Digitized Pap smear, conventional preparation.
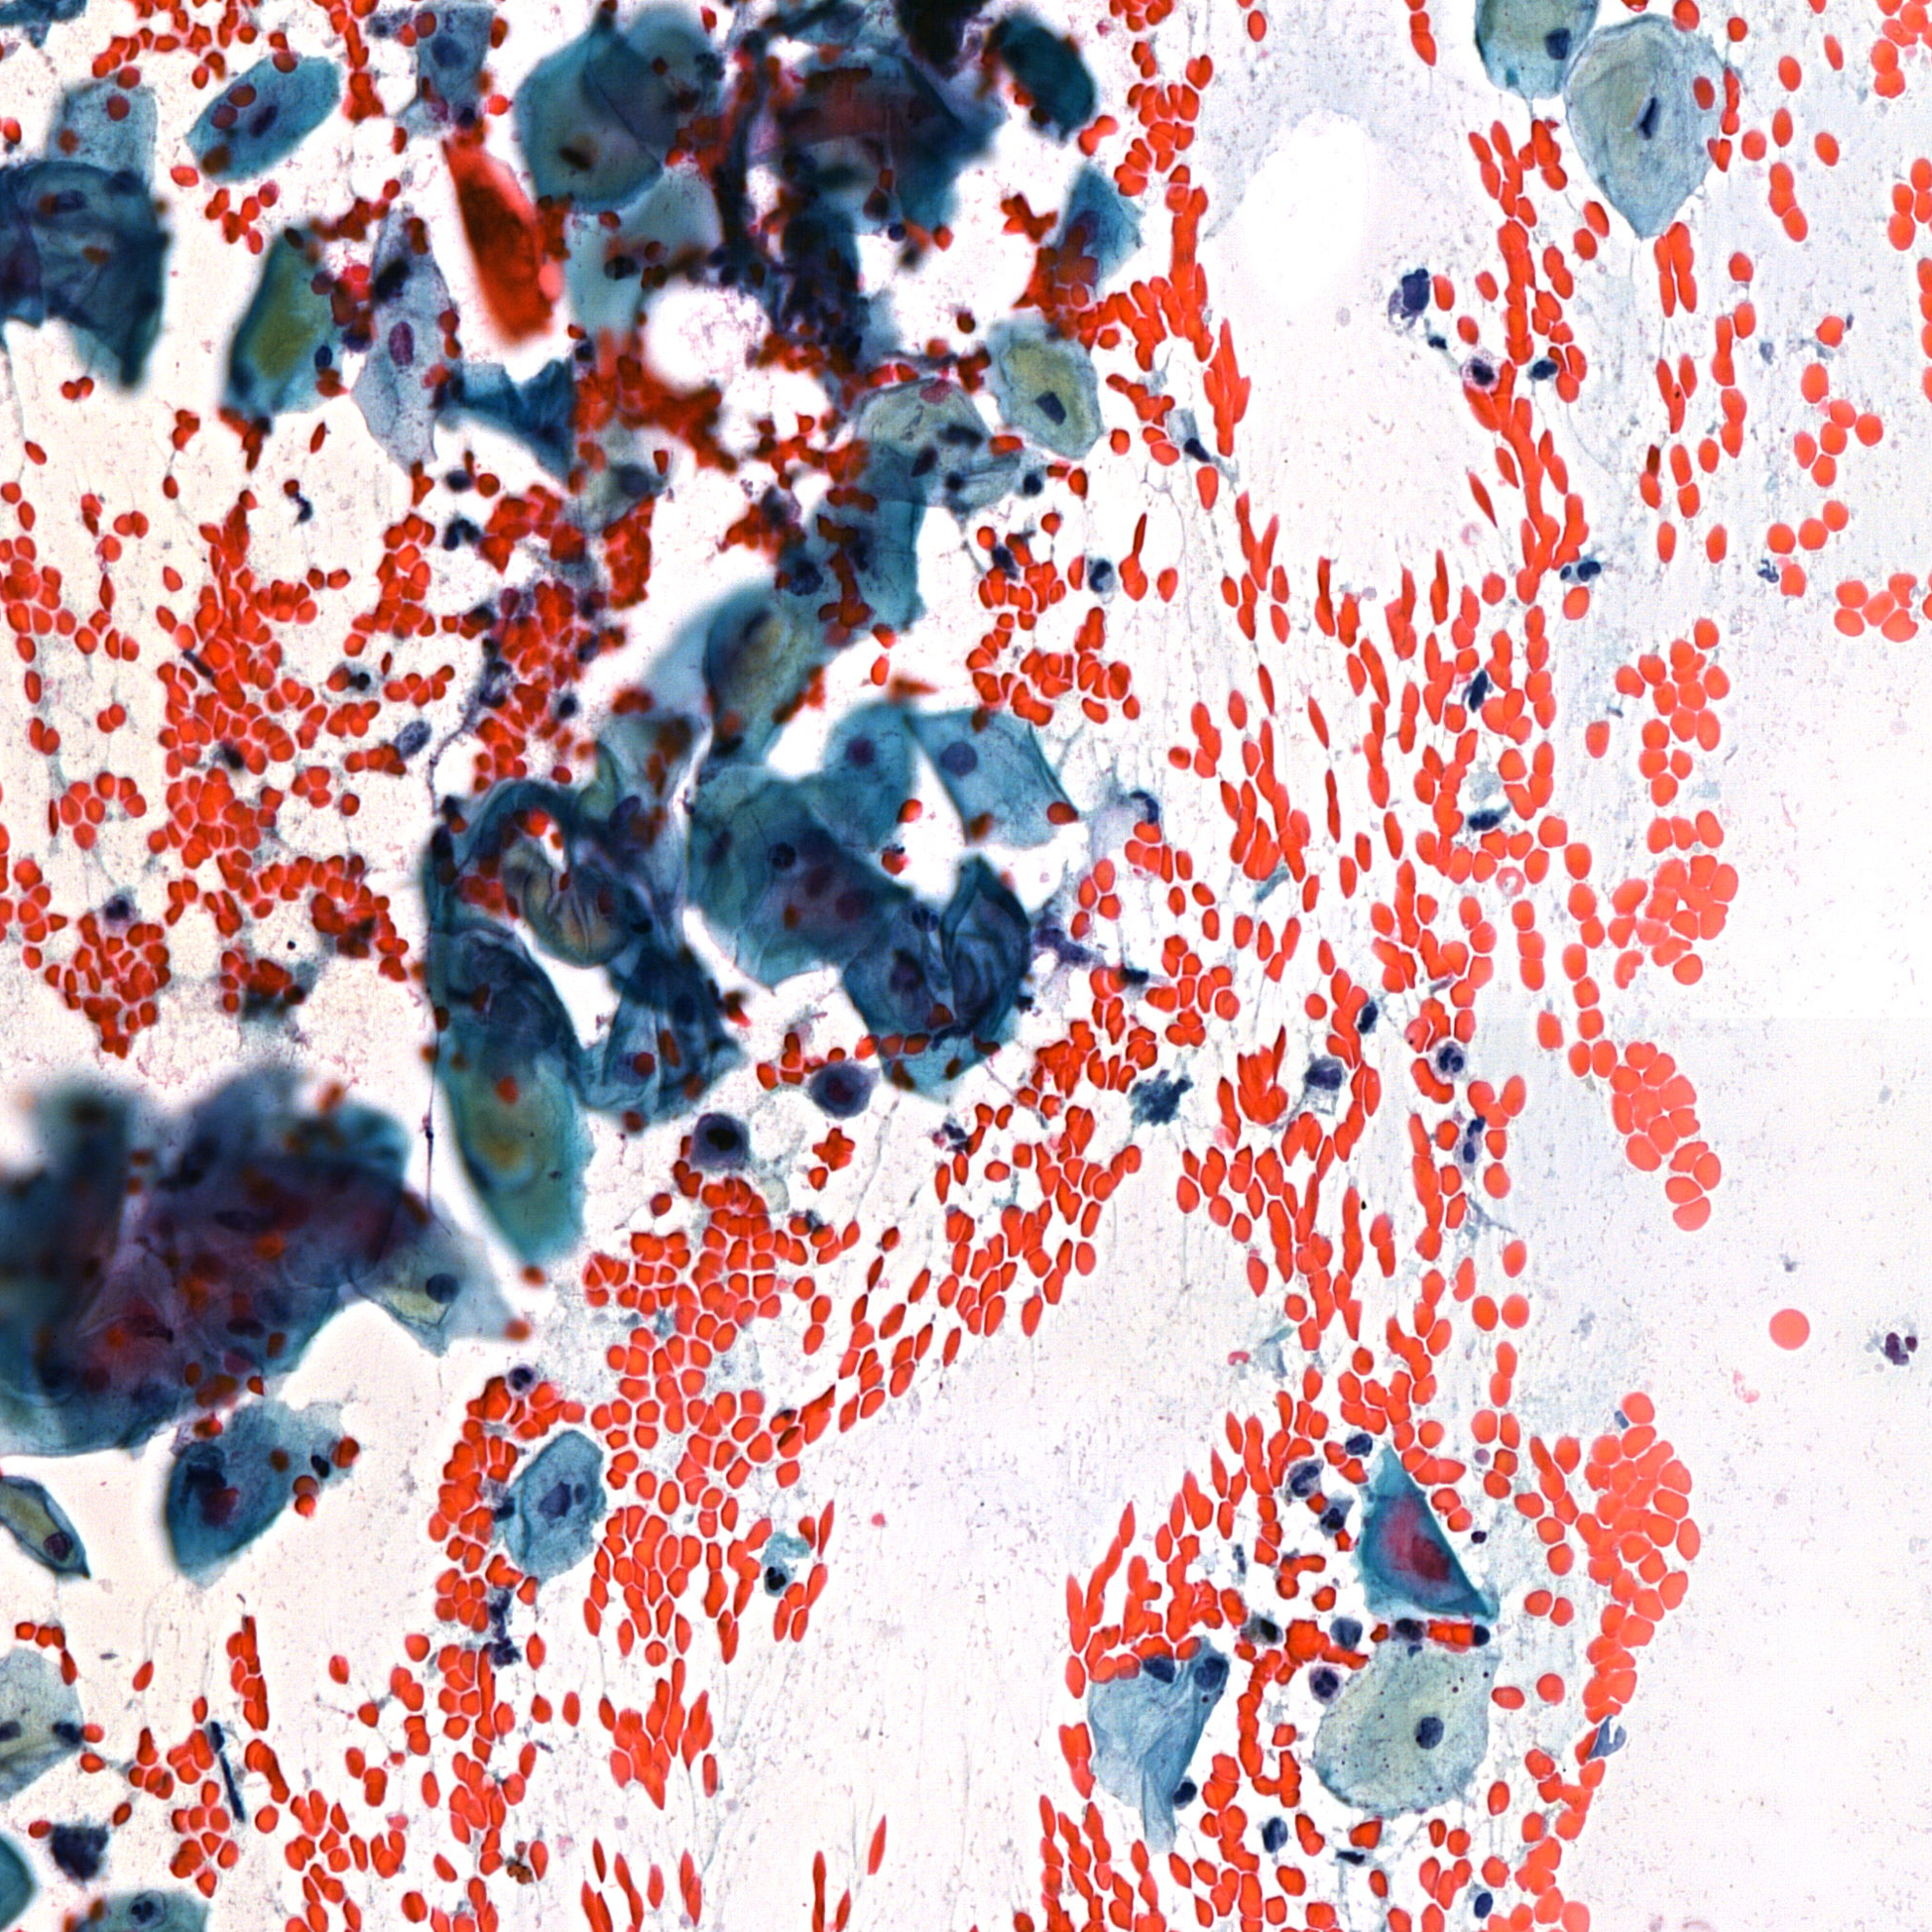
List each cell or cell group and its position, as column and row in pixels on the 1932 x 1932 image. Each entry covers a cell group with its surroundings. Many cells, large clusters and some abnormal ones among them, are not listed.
Normal, NILM at column 198, row 27
Normal, NILM at column 448, row 69
Normal, NILM at column 267, row 104
Normal, NILM at column 1616, row 151
Normal, NILM at column 999, row 785
Epithelial cell abnormality at column 252, row 1492
Normal, NILM at column 1147, row 1649
Normal, NILM at column 1404, row 1737
Normal, NILM at column 126, row 1918